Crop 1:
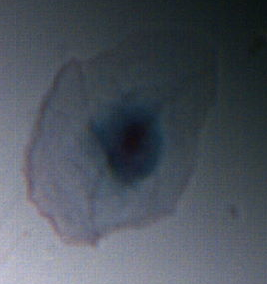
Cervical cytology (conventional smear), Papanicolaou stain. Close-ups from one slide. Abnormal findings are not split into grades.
Seen here: normal cells (NILM).
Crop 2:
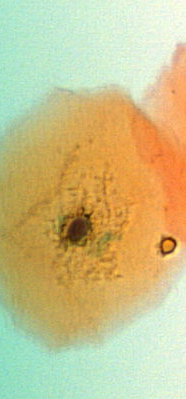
Normal cells (NILM).